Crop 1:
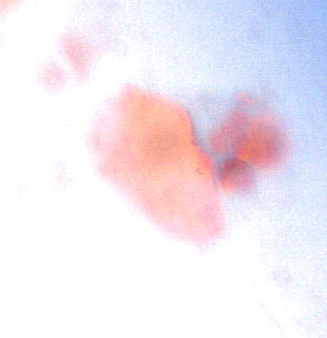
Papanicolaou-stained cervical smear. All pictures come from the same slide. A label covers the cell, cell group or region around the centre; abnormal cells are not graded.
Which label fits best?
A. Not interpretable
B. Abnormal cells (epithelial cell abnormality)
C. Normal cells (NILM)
A. Not interpretable
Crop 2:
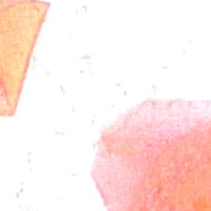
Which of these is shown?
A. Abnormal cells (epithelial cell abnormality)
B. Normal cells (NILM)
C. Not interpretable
C. Not interpretable
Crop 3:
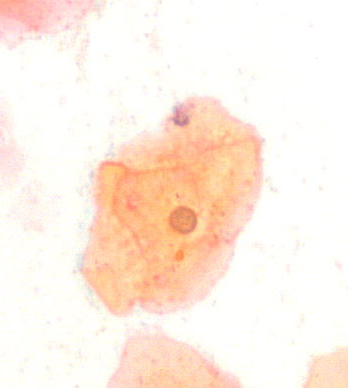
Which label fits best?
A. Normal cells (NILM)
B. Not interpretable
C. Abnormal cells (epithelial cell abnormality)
A. Normal cells (NILM)